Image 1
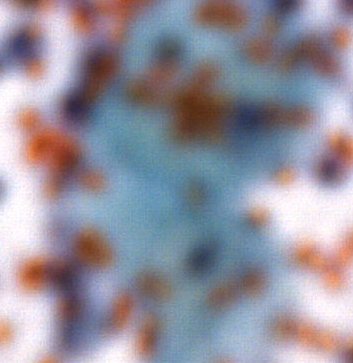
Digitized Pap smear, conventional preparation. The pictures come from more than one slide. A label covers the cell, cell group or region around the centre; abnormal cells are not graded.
{"screening_result": "not interpretable"}
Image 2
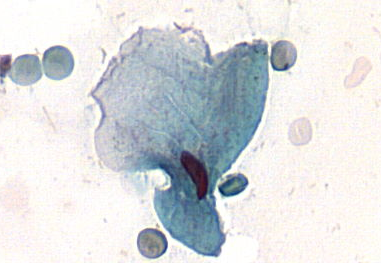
{"screening_result": "not interpretable"}